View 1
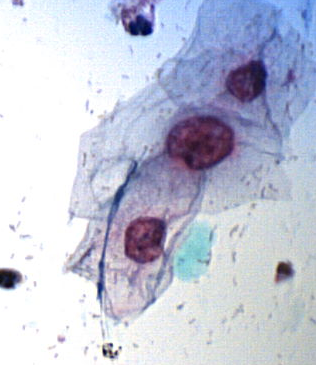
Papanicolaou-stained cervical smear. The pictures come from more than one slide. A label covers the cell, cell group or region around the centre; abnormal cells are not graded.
Screening result: abnormal epithelial cells
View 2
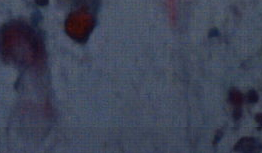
Screening result: not suitable for evaluation
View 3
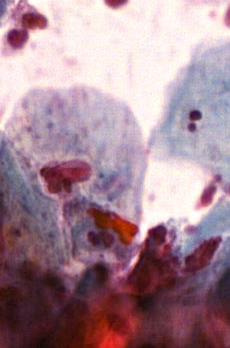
Screening result: negative for intraepithelial lesion or malignancy (NILM)
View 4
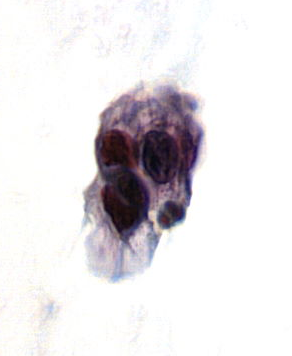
Screening result: abnormal epithelial cells